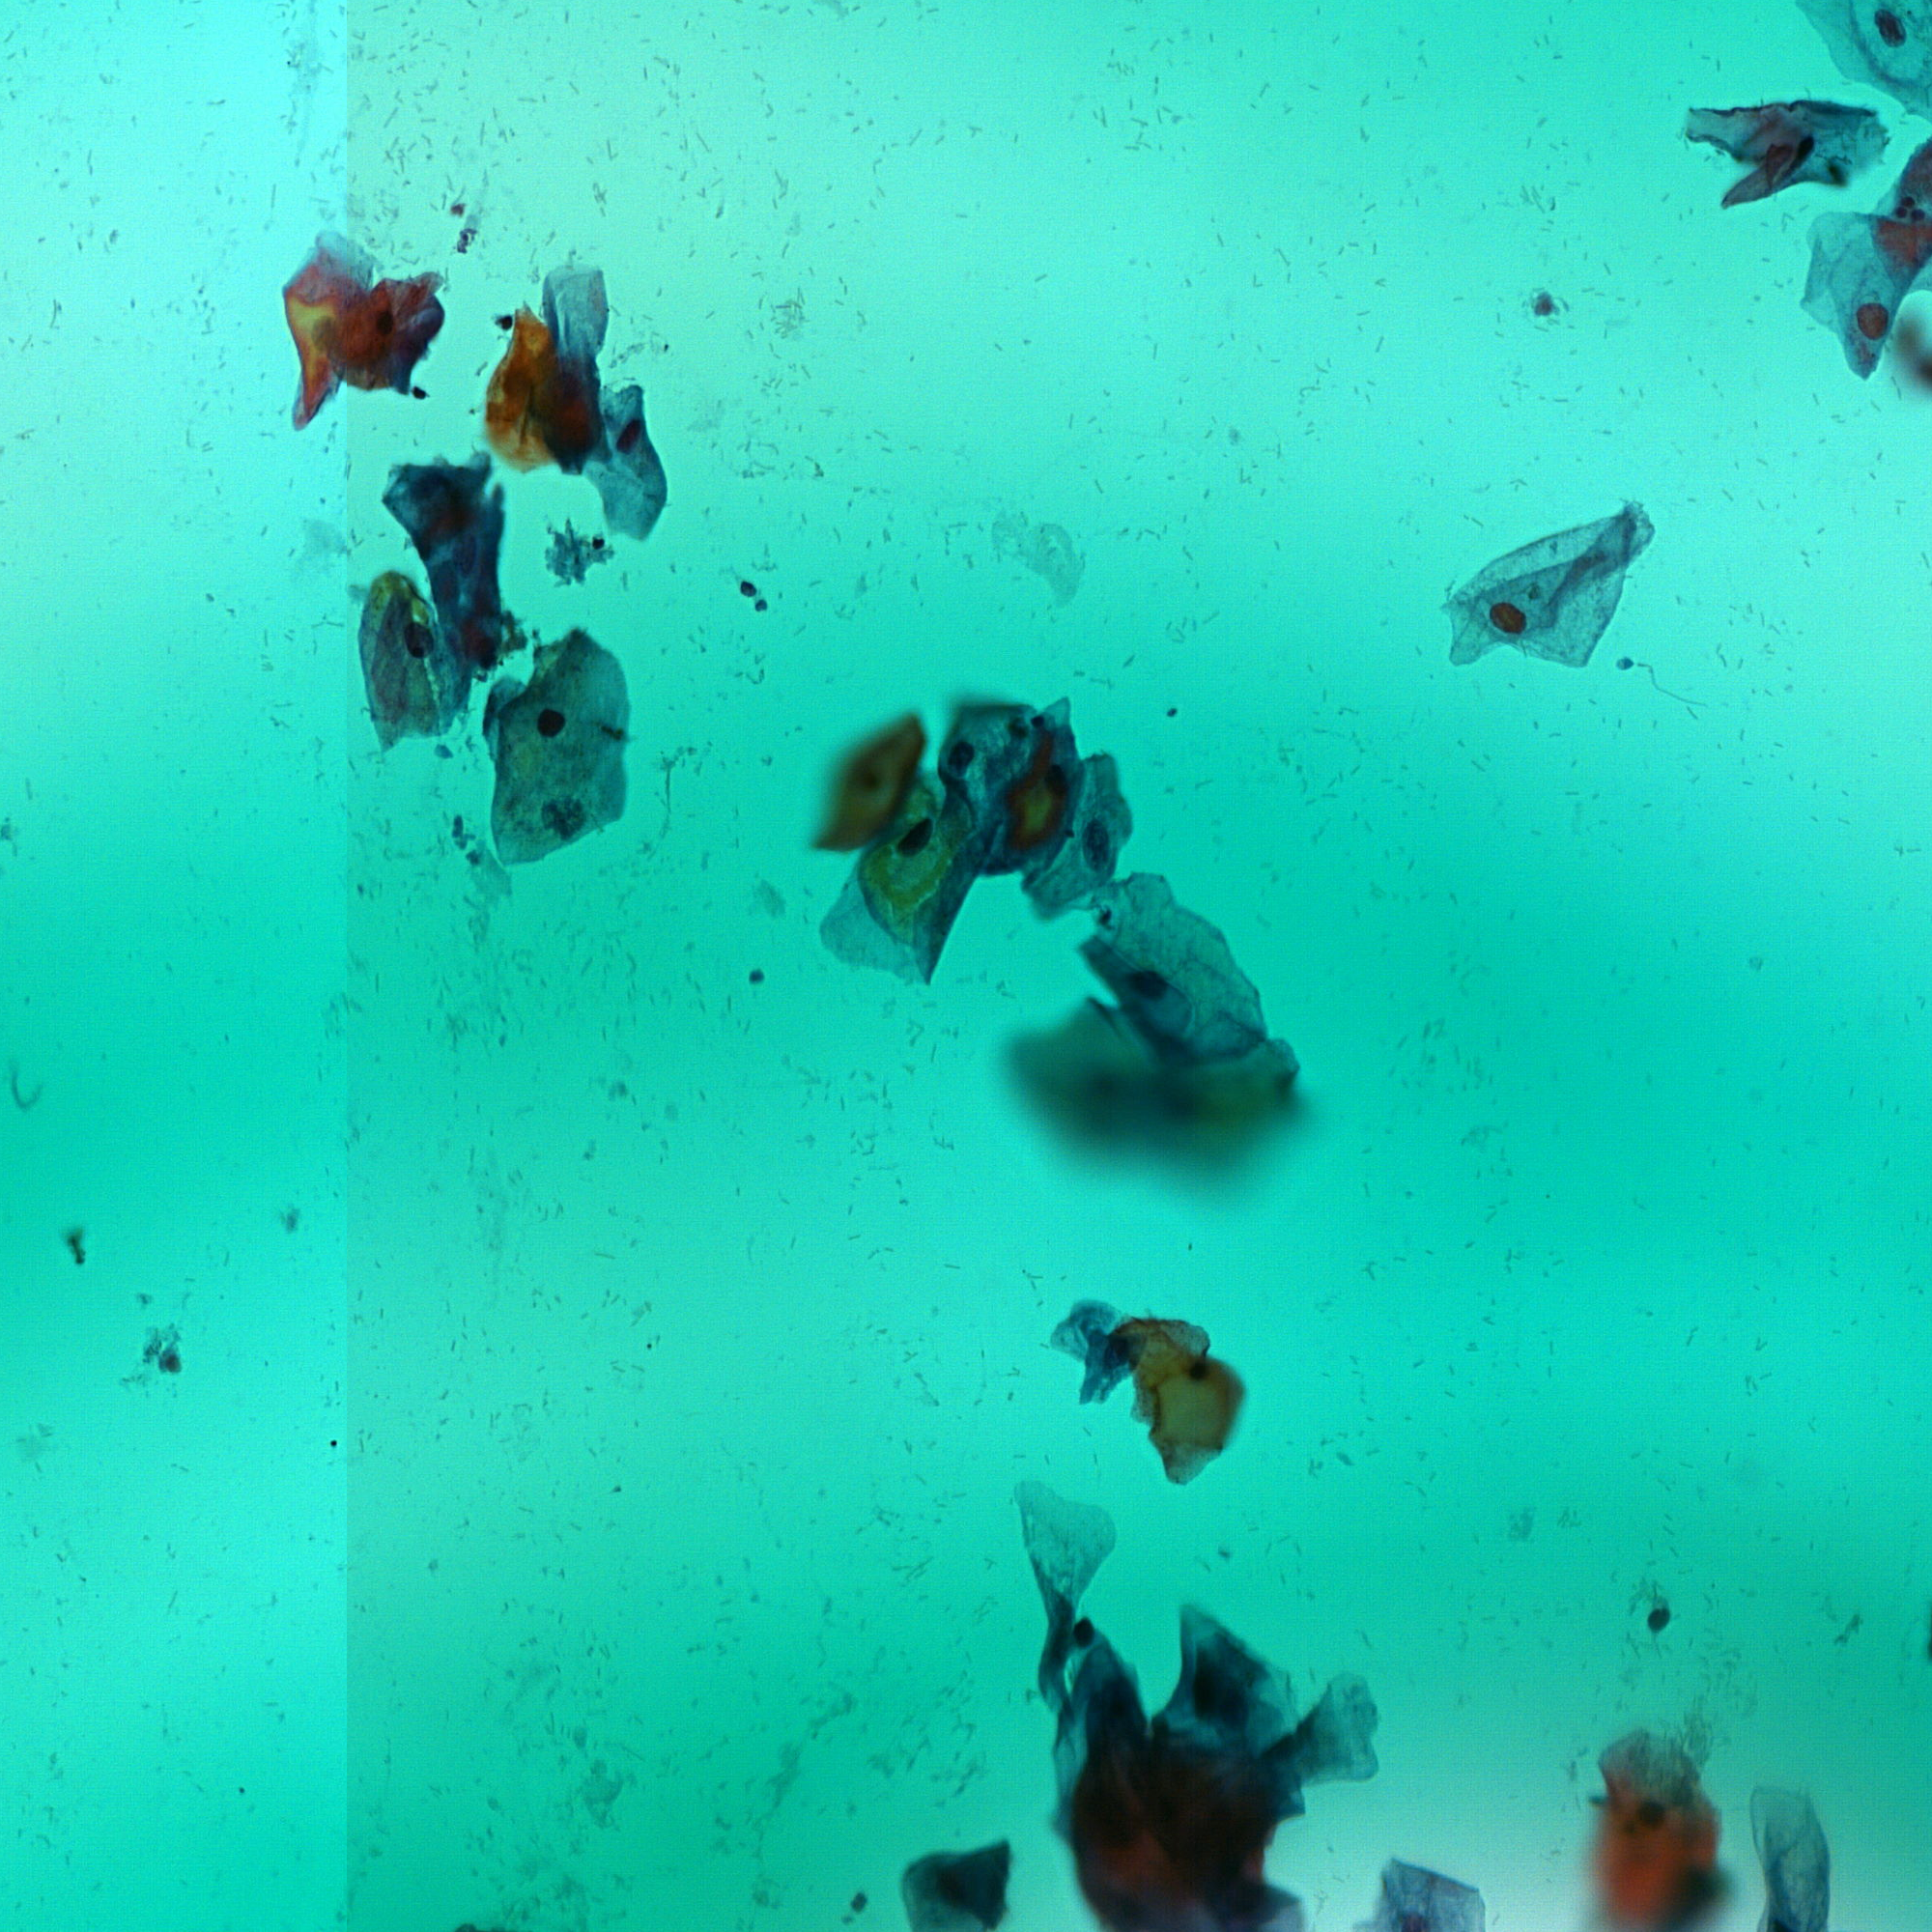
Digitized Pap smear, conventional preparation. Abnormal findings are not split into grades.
Unsuitable for assessment.